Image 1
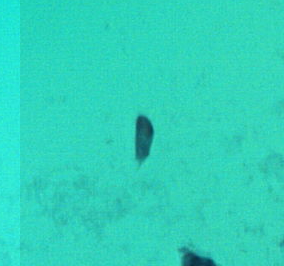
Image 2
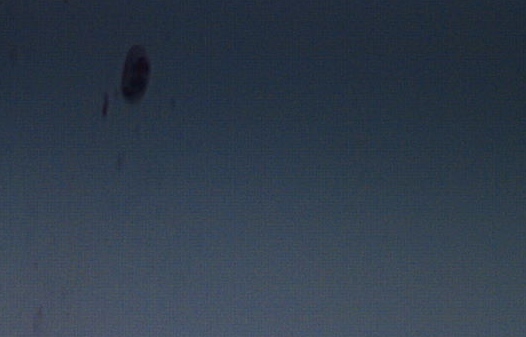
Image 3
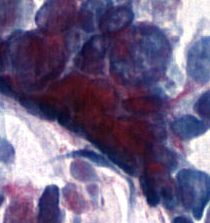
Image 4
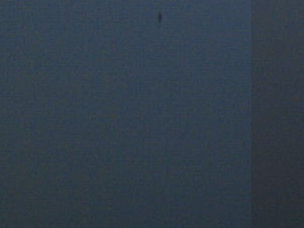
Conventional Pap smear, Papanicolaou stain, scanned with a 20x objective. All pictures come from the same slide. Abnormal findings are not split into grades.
Image 1: unsuitable for assessment
Image 2: unsuitable for assessment
Image 3: negative for intraepithelial lesion or malignancy (NILM)
Image 4: unsuitable for assessment